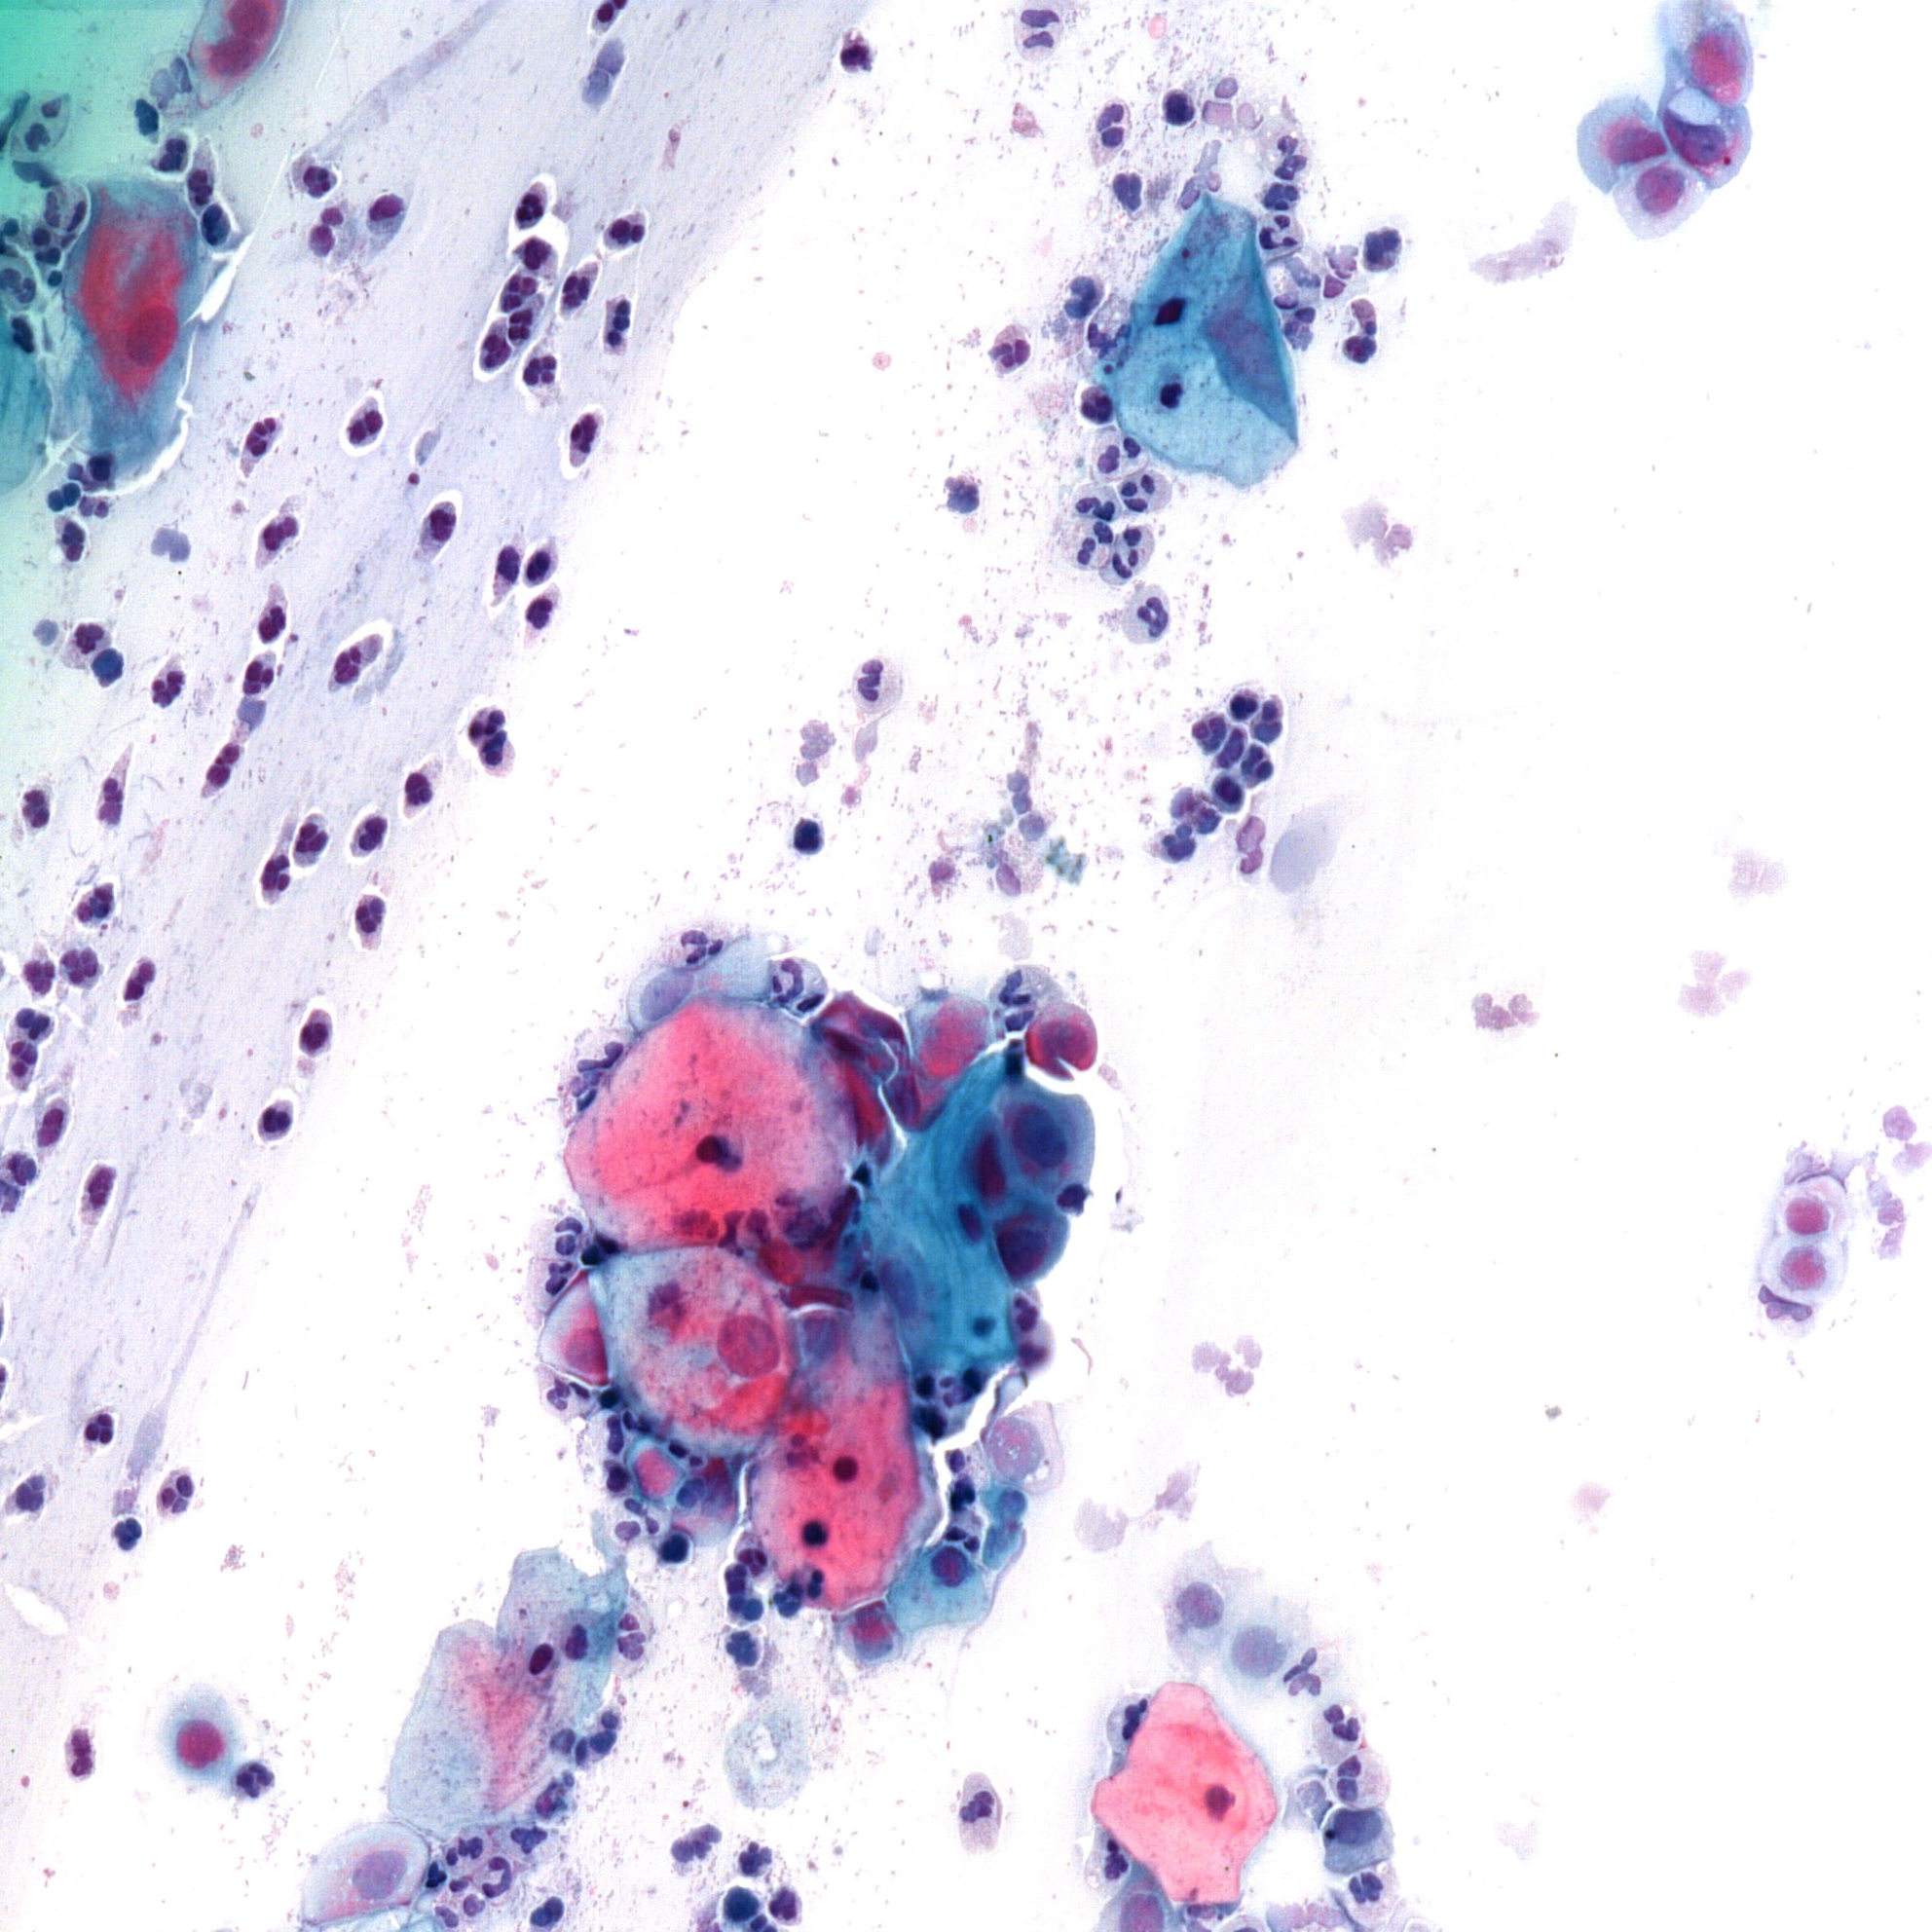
Digitized Pap smear, conventional preparation.
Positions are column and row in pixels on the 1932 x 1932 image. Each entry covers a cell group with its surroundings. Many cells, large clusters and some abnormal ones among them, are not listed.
Abnormal cells (epithelial cell abnormality): column 1662, row 149
Normal cells (NILM): column 1192, row 354; column 535, row 1640